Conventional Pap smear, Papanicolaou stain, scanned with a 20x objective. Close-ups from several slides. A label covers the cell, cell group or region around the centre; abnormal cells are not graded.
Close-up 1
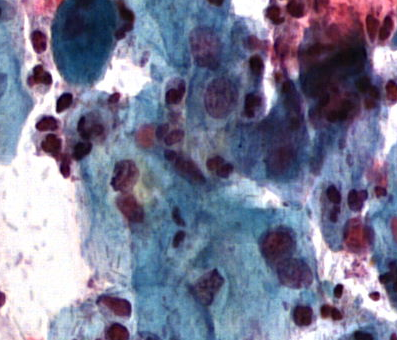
Classified as abnormal cells (epithelial cell abnormality).
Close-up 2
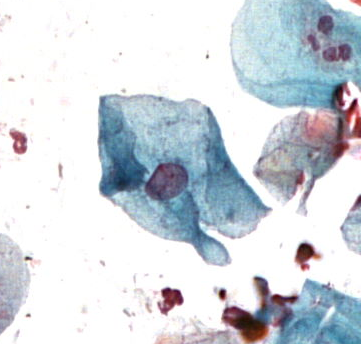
Read as normal, NILM.
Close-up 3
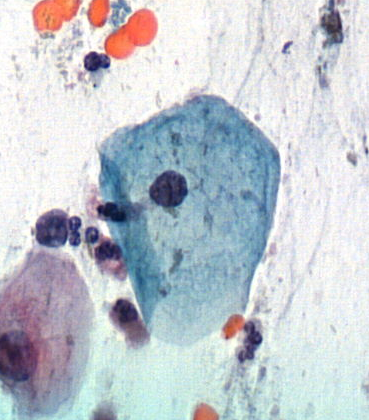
Classified as normal, NILM.
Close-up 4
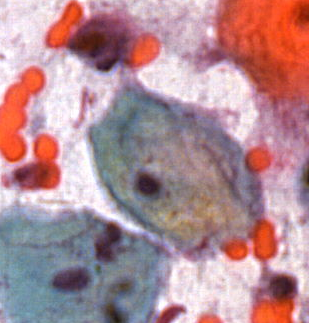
Normal, NILM.
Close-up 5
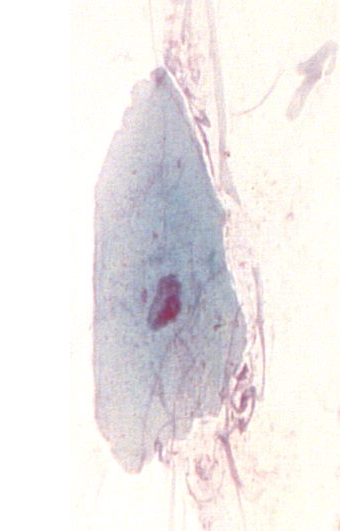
Seen here: abnormal cells (epithelial cell abnormality).